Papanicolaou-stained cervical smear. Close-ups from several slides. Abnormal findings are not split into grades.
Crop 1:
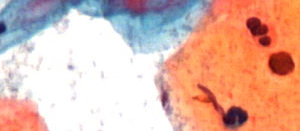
Interpretation: negative for intraepithelial lesion or malignancy (NILM).
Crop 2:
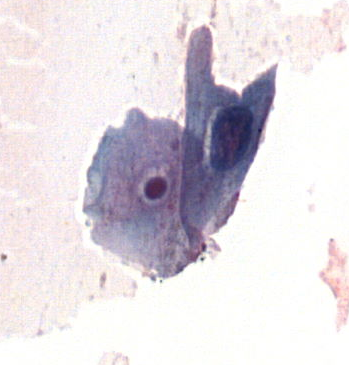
Seen here: epithelial cell abnormality.
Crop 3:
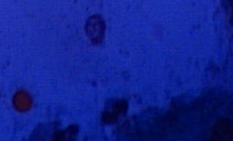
Seen here: not suitable for evaluation.
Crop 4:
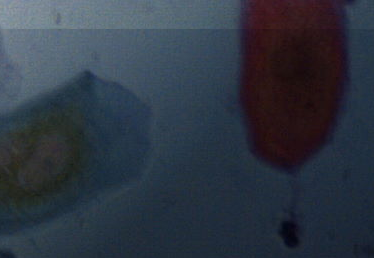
Read as not suitable for evaluation.
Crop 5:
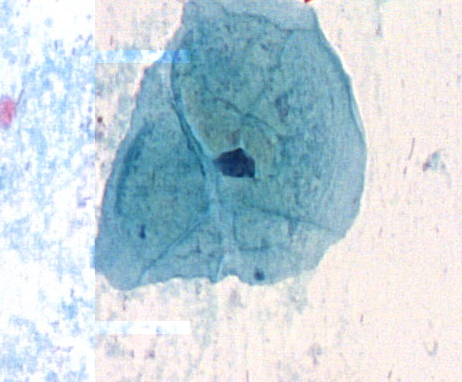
Negative for intraepithelial lesion or malignancy (NILM).
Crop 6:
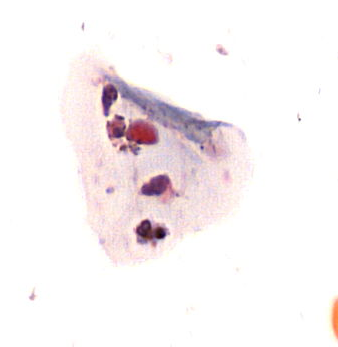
Read as negative for intraepithelial lesion or malignancy (NILM).